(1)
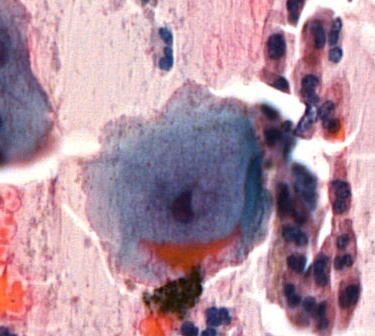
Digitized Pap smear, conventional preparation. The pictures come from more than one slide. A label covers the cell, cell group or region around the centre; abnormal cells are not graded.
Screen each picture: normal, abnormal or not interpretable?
Classified as no epithelial abnormality (NILM).
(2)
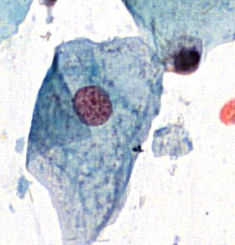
No epithelial abnormality (NILM).
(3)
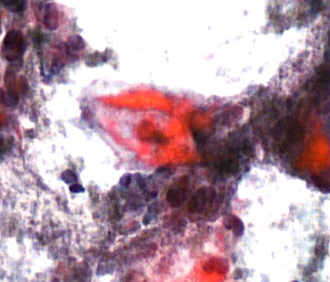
Interpretation: unsuitable for assessment.
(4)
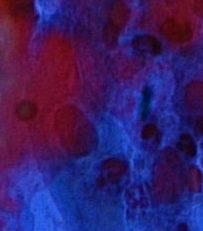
Interpretation: unsuitable for assessment.
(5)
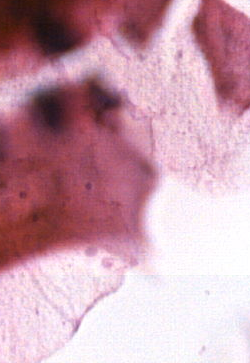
Read as unsuitable for assessment.